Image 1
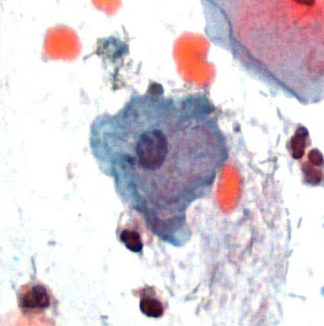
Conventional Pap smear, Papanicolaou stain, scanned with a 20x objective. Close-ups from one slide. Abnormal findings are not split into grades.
Classified as normal, NILM.
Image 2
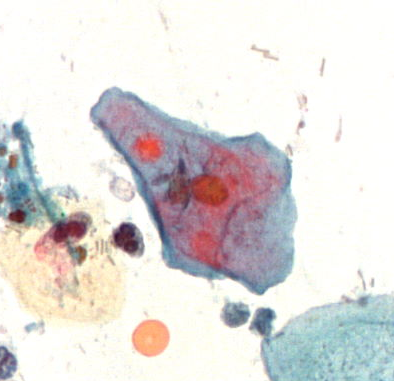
Seen here: normal, NILM.
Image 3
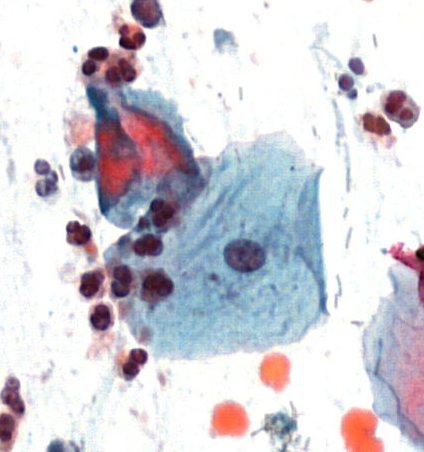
Read as normal, NILM.
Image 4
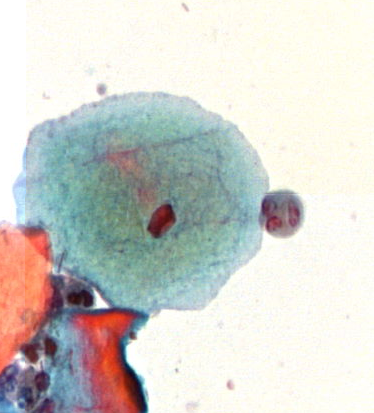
Seen here: normal, NILM.
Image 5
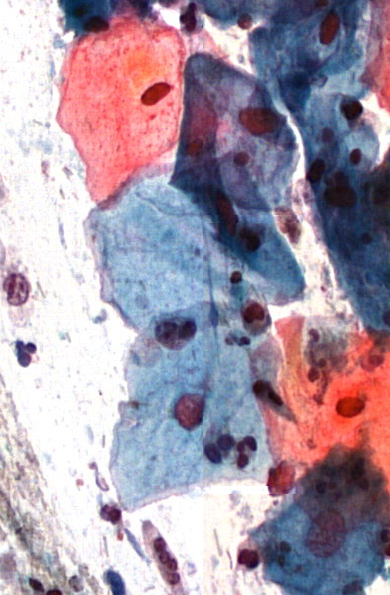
Classified as normal, NILM.
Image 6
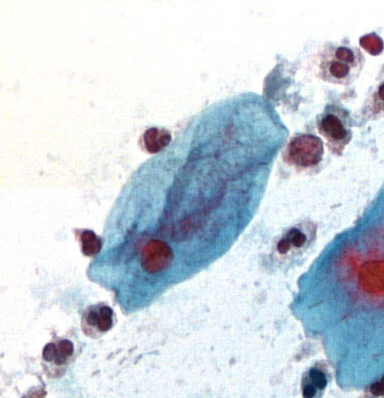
Seen here: normal, NILM.
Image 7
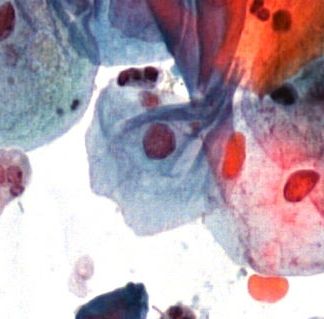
Seen here: normal, NILM.
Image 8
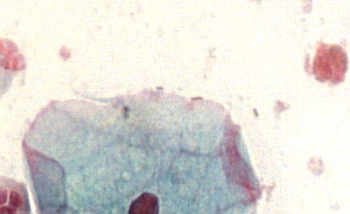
Seen here: not suitable for evaluation.